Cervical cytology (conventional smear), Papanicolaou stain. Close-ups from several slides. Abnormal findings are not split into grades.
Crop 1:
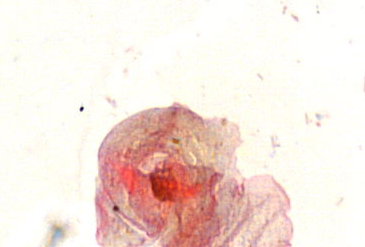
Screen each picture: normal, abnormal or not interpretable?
Seen here: unsuitable for assessment.
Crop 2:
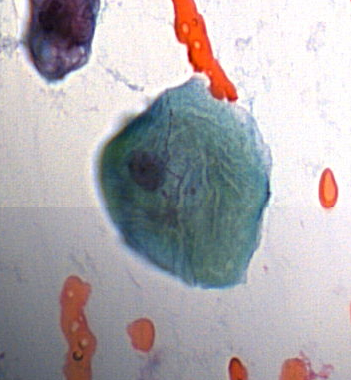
Read as normal cells (NILM).